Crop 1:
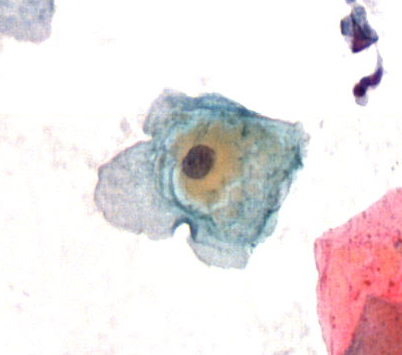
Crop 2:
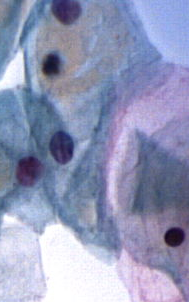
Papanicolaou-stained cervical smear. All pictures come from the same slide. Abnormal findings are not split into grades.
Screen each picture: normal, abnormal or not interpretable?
Crop 1: no epithelial abnormality (NILM)
Crop 2: no epithelial abnormality (NILM)